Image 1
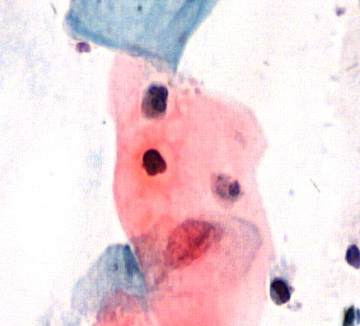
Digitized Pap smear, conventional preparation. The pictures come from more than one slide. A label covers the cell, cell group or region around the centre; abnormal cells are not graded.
Screening result: unsuitable for assessment
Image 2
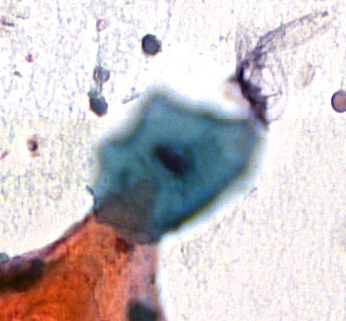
Screening result: unsuitable for assessment
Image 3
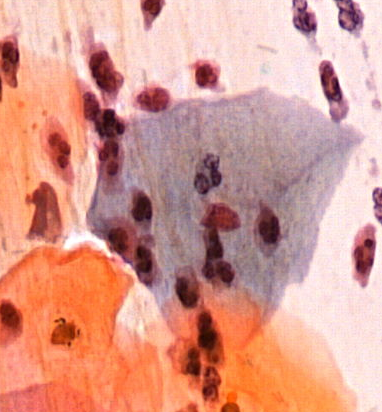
Screening result: no epithelial abnormality (NILM)
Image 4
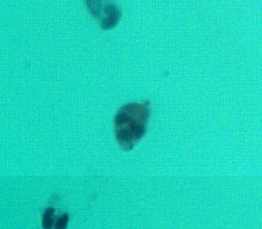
Screening result: unsuitable for assessment
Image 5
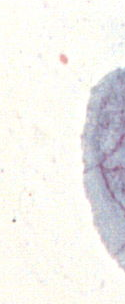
Screening result: unsuitable for assessment
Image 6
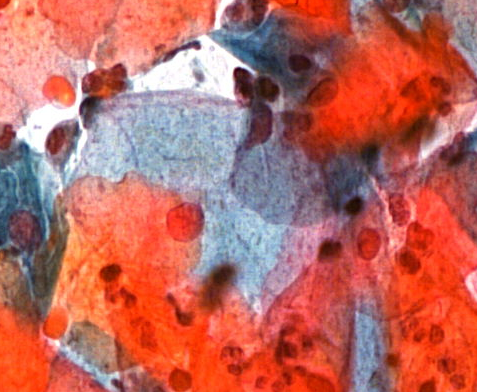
Screening result: no epithelial abnormality (NILM)
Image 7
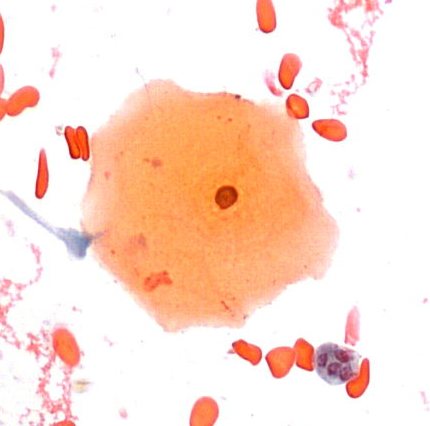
Screening result: no epithelial abnormality (NILM)
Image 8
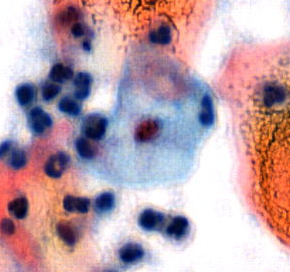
Screening result: unsuitable for assessment